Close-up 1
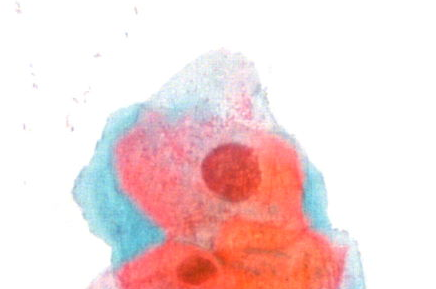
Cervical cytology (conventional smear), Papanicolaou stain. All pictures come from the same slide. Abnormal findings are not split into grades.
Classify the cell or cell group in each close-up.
Seen here: abnormal epithelial cells.
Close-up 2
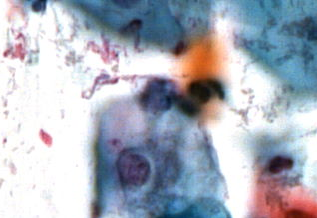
Interpretation: normal cells (NILM).
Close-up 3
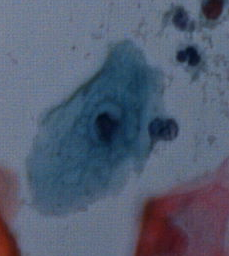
Seen here: normal cells (NILM).
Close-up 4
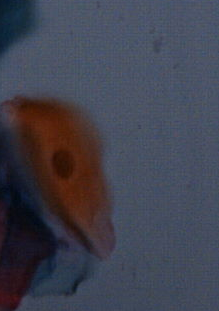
Classified as normal cells (NILM).
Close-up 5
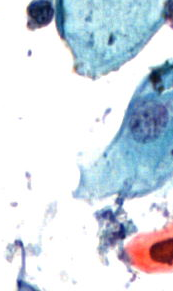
Abnormal epithelial cells.
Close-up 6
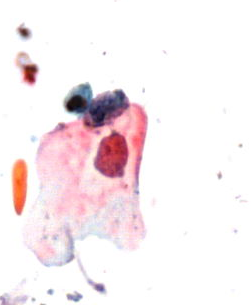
Interpretation: abnormal epithelial cells.